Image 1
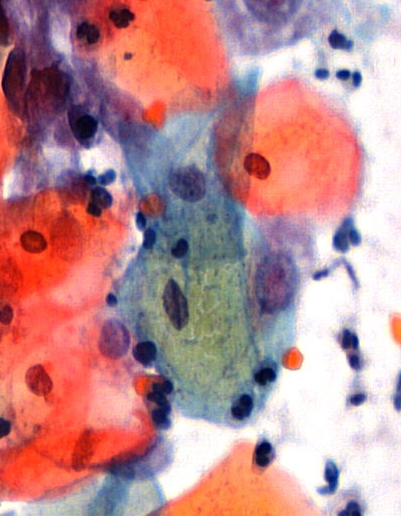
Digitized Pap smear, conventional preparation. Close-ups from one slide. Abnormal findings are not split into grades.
Read as no epithelial abnormality (NILM).
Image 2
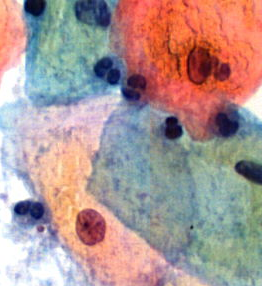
Read as no epithelial abnormality (NILM).
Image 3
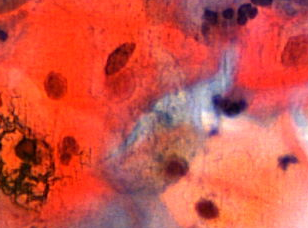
Seen here: no epithelial abnormality (NILM).
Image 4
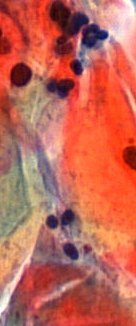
Read as not interpretable.